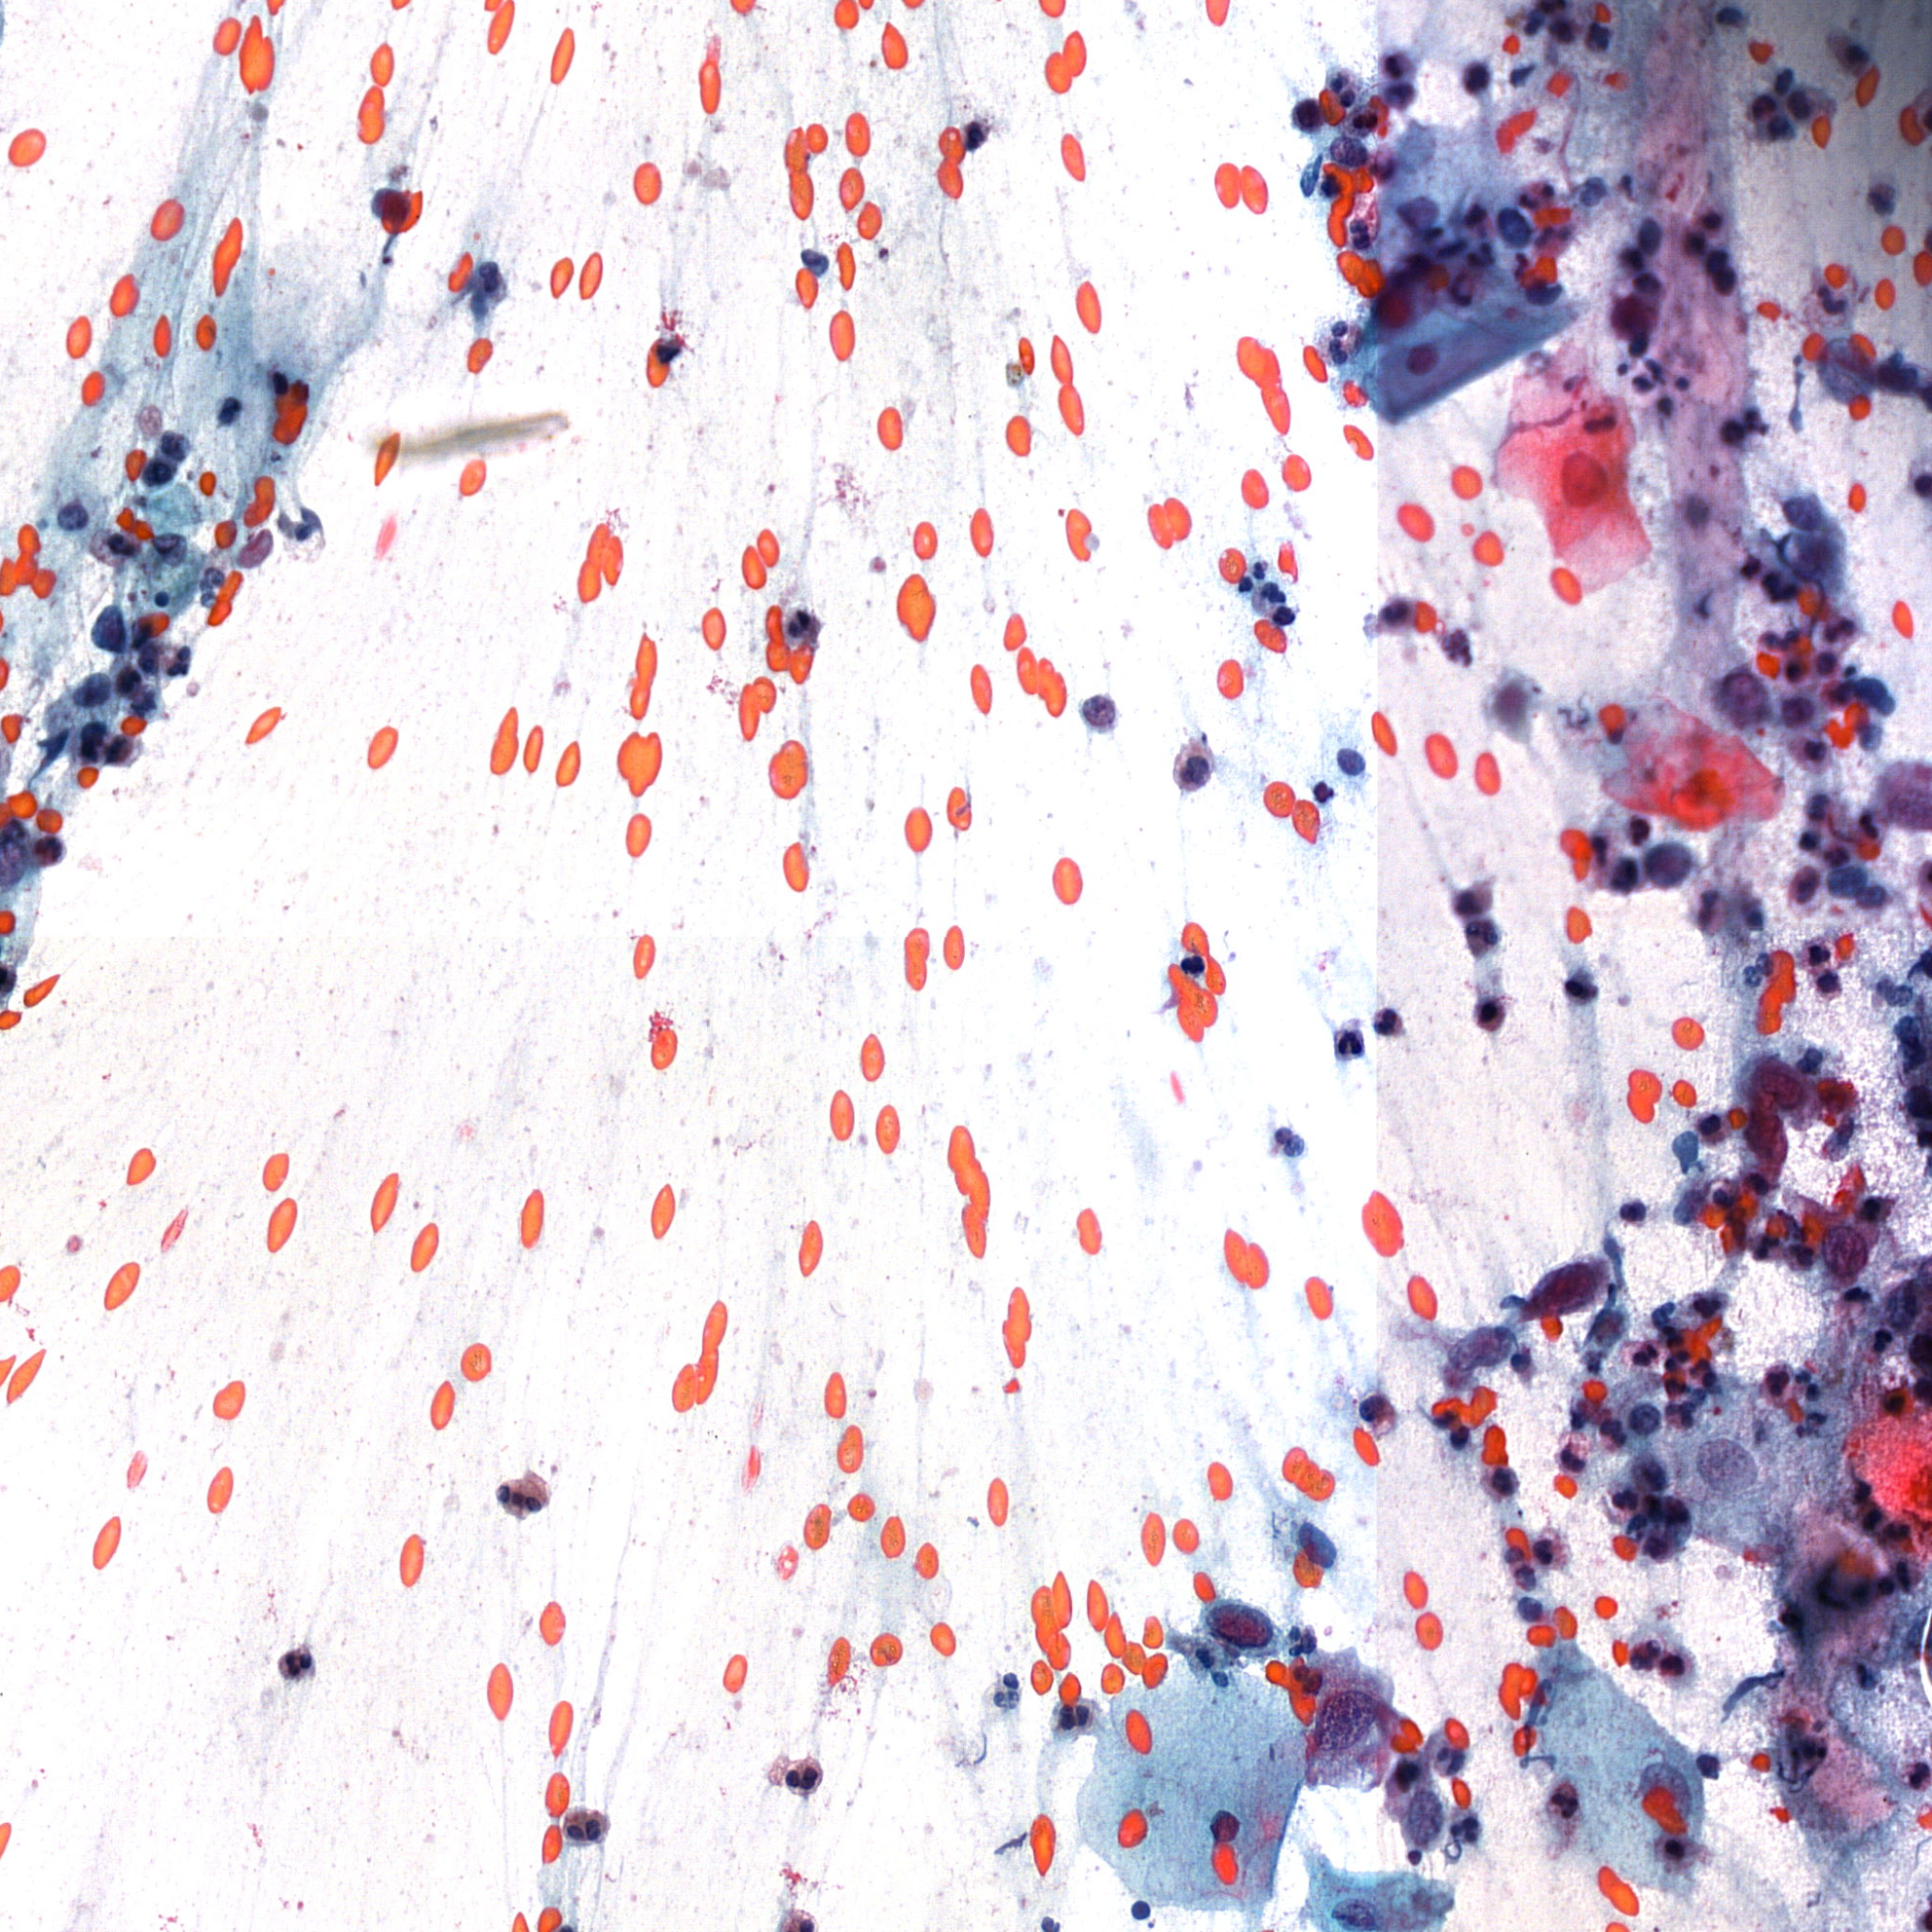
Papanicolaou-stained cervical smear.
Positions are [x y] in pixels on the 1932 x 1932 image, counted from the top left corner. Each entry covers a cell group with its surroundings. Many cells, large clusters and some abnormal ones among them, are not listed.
1. Abnormal cells (epithelial cell abnormality): [26 647]
2. Abnormal cells (epithelial cell abnormality): [1876 1102]
3. Abnormal cells (epithelial cell abnormality): [1671 1468]
4. Not interpretable: [1853 1610]
5. Normal cells (NILM): [1614 1752]
6. Abnormal cells (epithelial cell abnormality): [1797 1780]
7. Abnormal cells (epithelial cell abnormality): [1379 1904]